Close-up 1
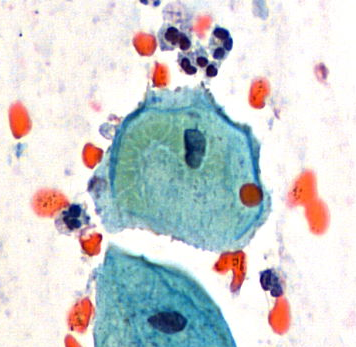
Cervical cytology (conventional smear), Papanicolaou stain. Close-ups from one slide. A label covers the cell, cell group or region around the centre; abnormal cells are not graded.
Seen here: no epithelial abnormality (NILM).
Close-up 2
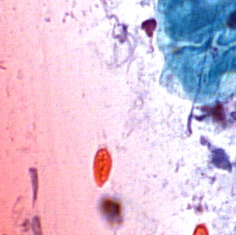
Read as unsuitable for assessment.